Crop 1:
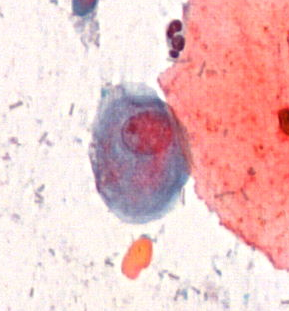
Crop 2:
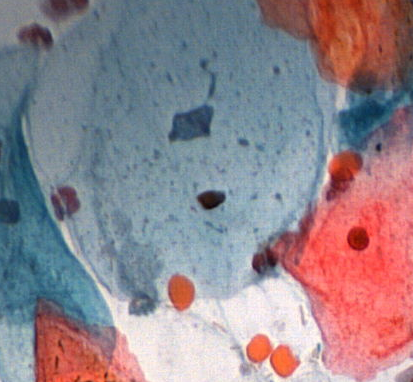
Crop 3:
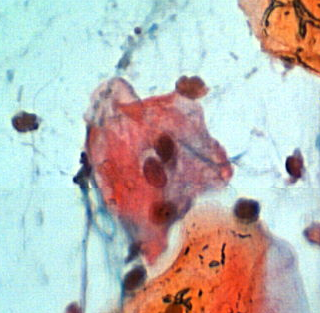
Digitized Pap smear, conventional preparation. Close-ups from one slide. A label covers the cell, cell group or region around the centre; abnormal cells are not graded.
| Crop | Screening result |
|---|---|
| 1 | abnormal cells (epithelial cell abnormality) |
| 2 | normal, NILM |
| 3 | normal, NILM |